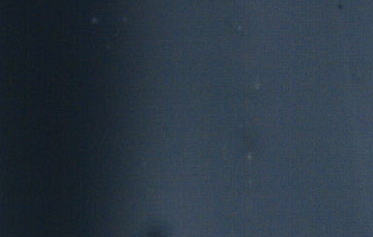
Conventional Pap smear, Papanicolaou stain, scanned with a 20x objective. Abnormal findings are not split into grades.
Seen here: not suitable for evaluation.